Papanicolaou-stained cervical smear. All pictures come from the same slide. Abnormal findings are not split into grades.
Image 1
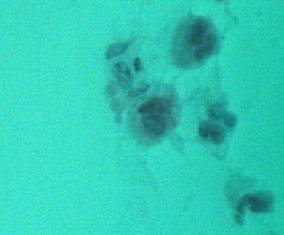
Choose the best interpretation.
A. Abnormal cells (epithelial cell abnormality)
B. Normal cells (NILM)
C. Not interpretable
C. Not interpretable
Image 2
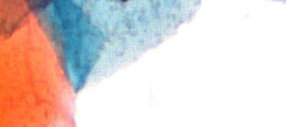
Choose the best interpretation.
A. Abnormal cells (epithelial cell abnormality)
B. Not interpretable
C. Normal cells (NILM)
B. Not interpretable